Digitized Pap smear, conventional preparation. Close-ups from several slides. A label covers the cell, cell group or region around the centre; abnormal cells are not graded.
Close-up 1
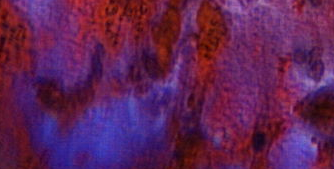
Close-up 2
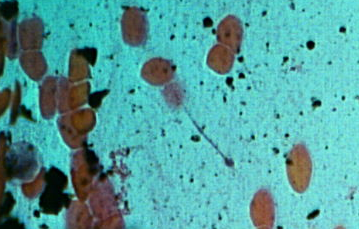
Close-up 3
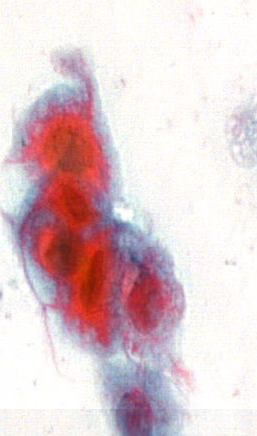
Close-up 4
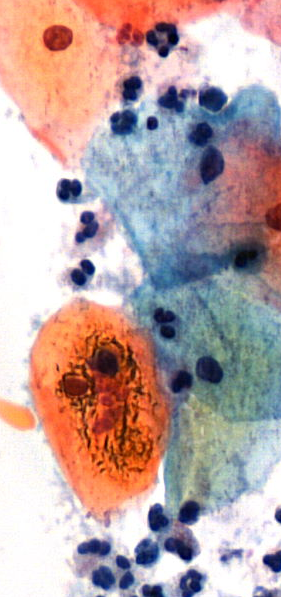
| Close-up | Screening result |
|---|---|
| 1 | not interpretable |
| 2 | not interpretable |
| 3 | abnormal epithelial cells |
| 4 | normal, NILM |